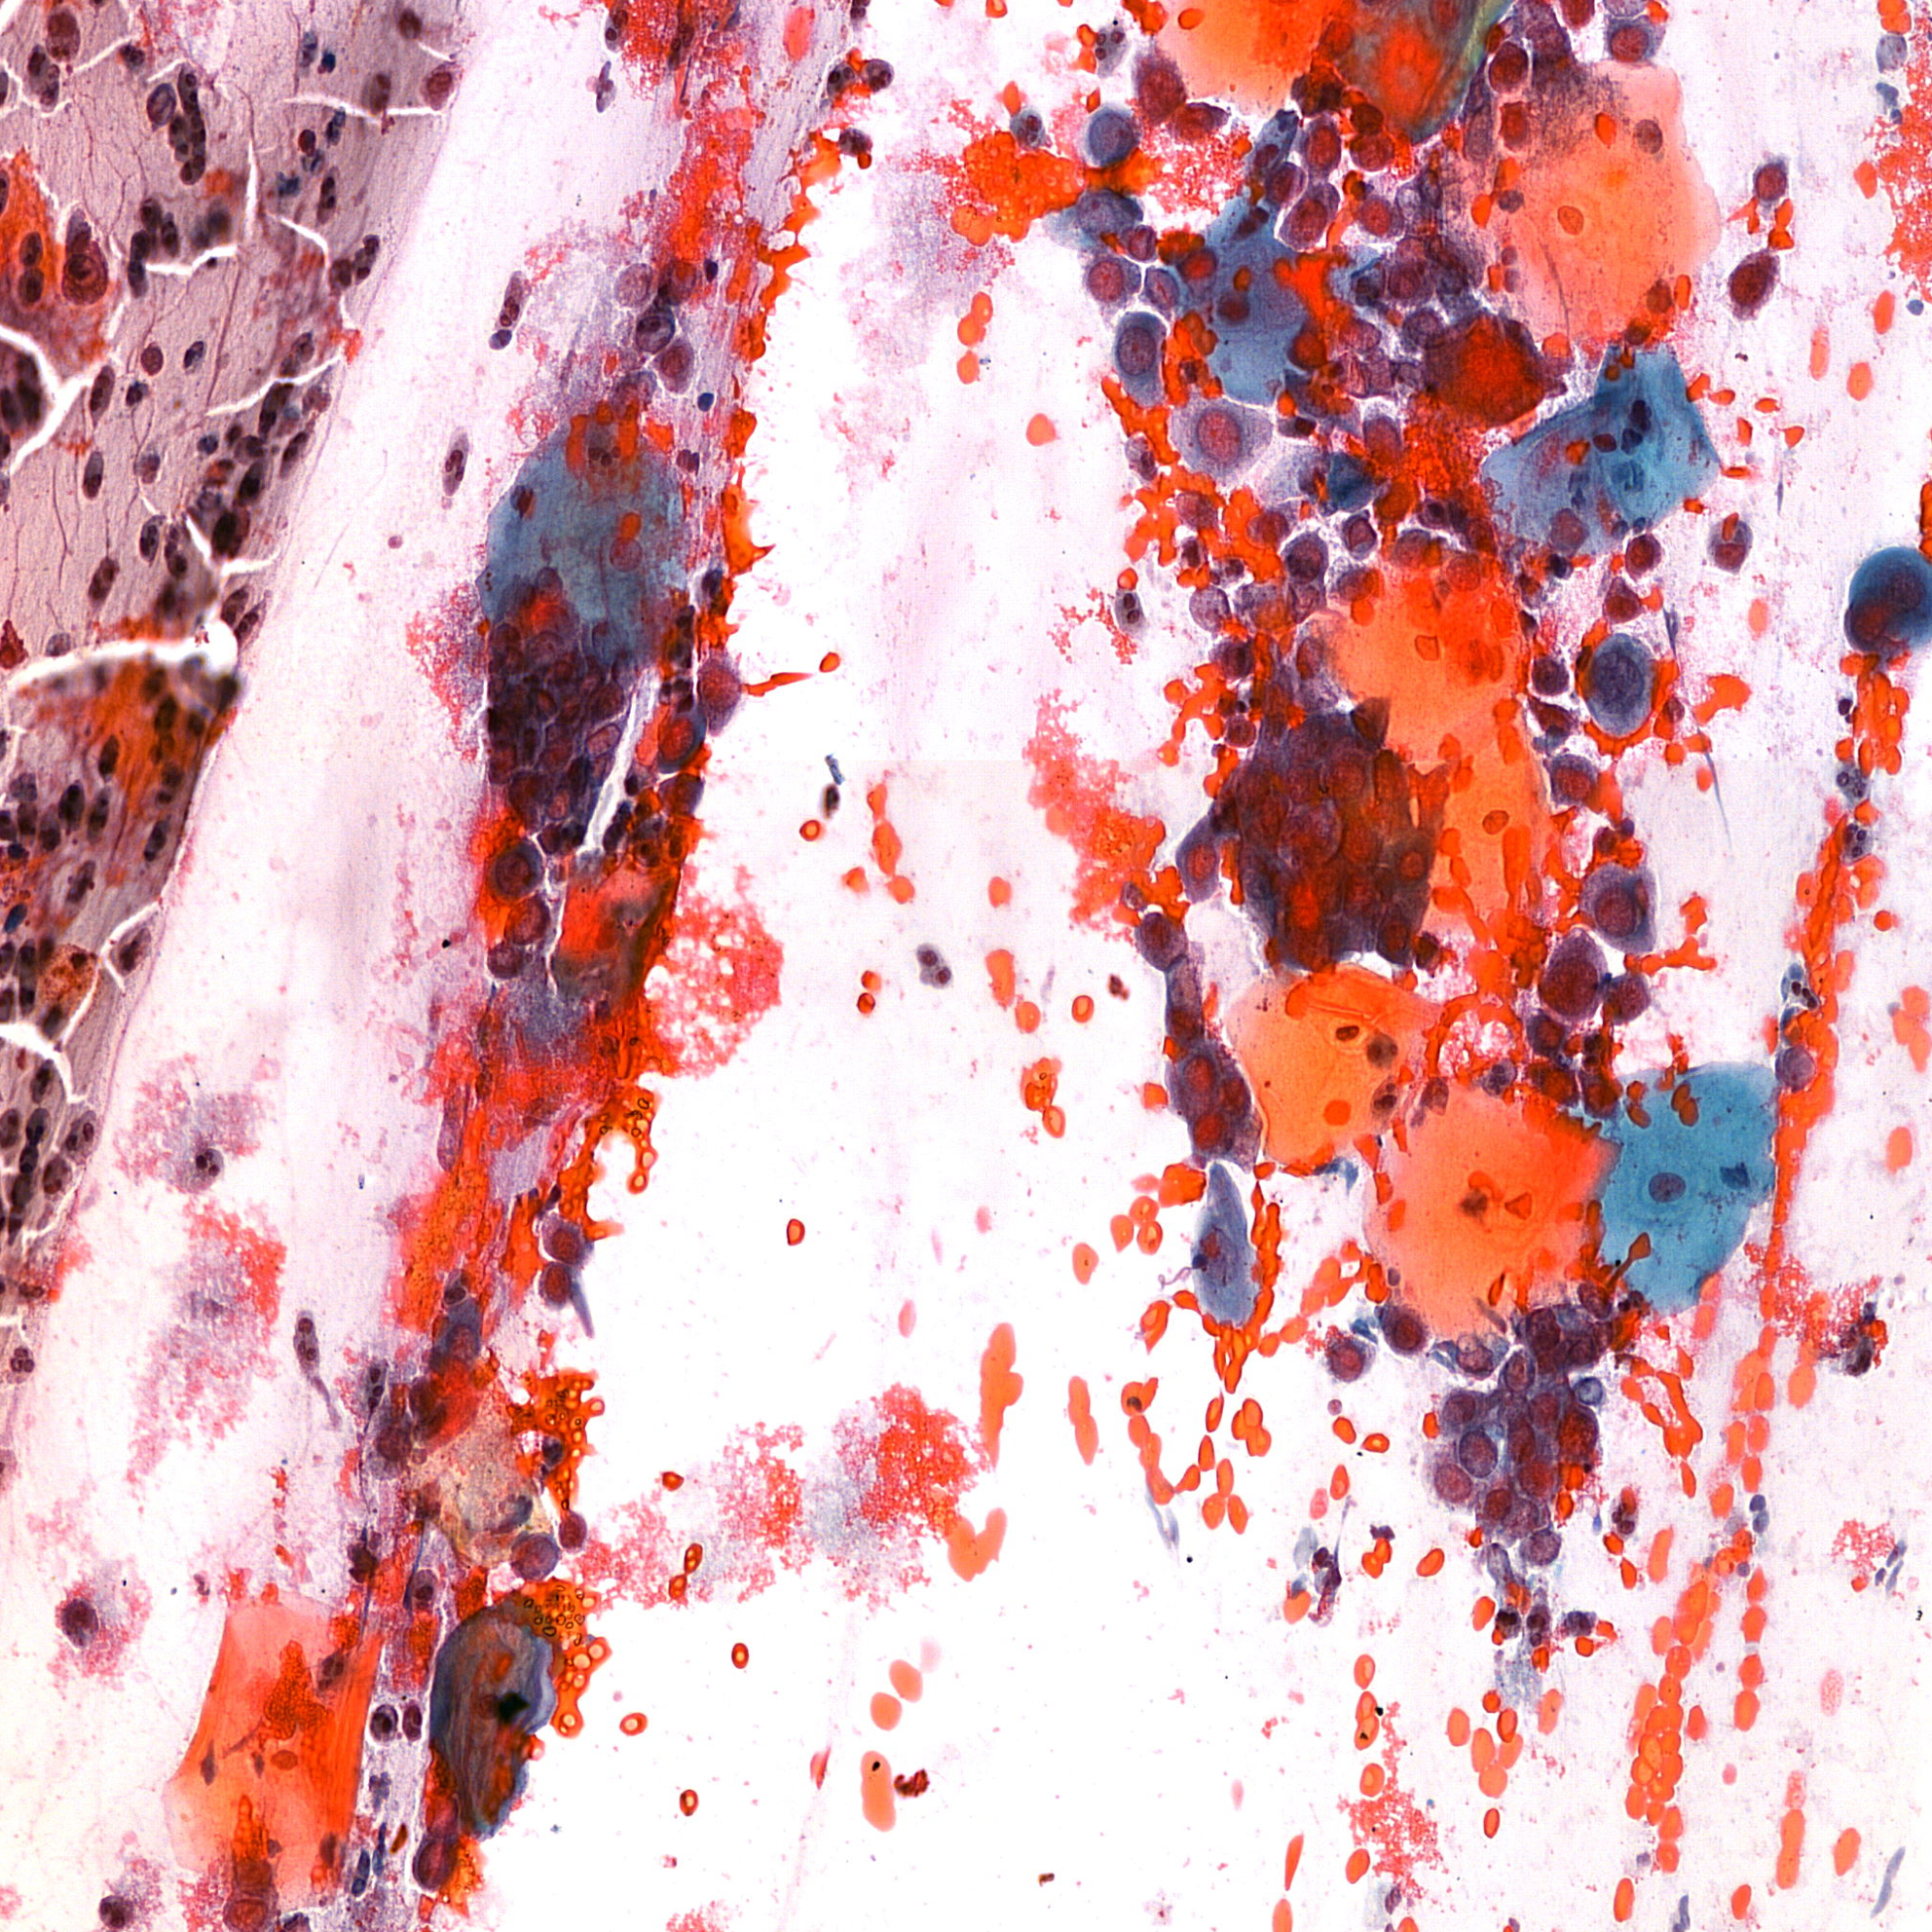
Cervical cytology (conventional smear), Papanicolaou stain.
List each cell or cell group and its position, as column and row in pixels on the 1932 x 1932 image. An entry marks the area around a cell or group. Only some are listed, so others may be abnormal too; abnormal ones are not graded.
- column 1554, row 11: normal cells (NILM)
- column 1355, row 98: normal cells (NILM)
- column 1313, row 283: normal cells (NILM)
- column 1186, row 382: normal cells (NILM)
- column 1218, row 518: normal cells (NILM)
- column 1652, row 703: abnormal cells (epithelial cell abnormality)
- column 1534, row 1470: normal cells (NILM)